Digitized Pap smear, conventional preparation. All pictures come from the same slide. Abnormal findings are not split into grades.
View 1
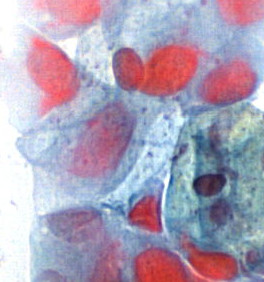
Screening result: epithelial cell abnormality
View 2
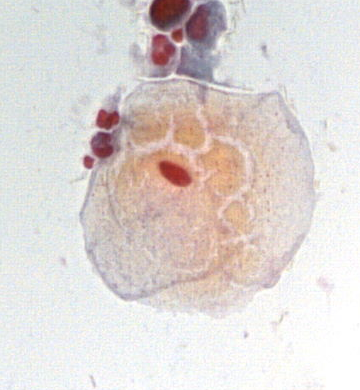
Screening result: no epithelial abnormality (NILM)
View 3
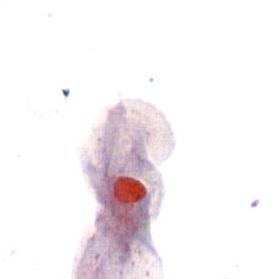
Screening result: no epithelial abnormality (NILM)
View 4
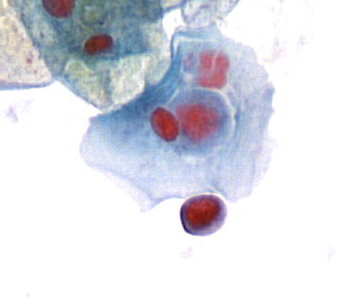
Screening result: no epithelial abnormality (NILM)
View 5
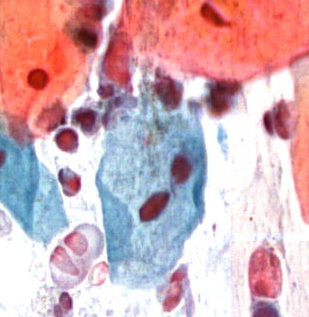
Screening result: no epithelial abnormality (NILM)
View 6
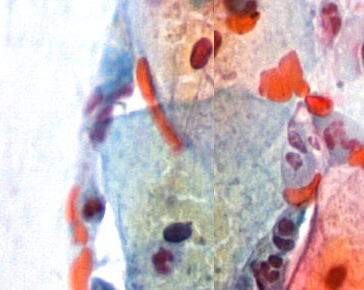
Screening result: no epithelial abnormality (NILM)
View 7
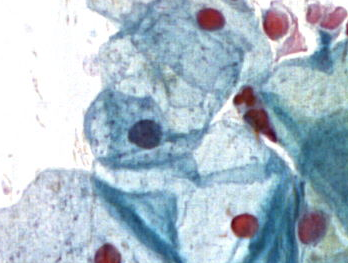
Screening result: epithelial cell abnormality
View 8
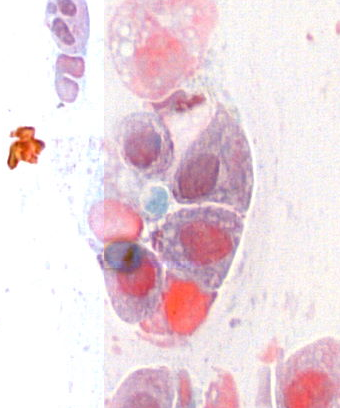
Screening result: epithelial cell abnormality